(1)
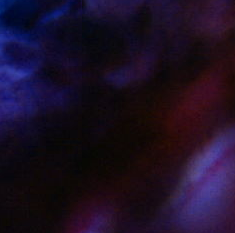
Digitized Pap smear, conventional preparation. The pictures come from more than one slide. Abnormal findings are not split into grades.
Not interpretable.
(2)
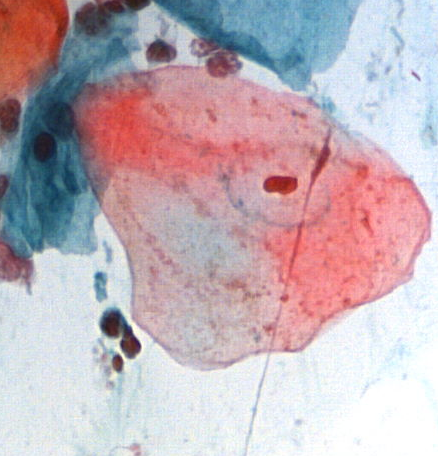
Negative for intraepithelial lesion or malignancy (NILM).
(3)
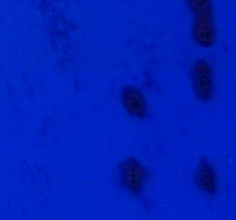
Read as not interpretable.
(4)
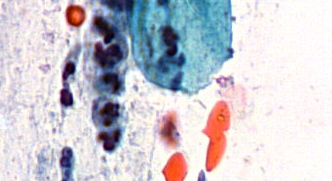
Classified as not interpretable.
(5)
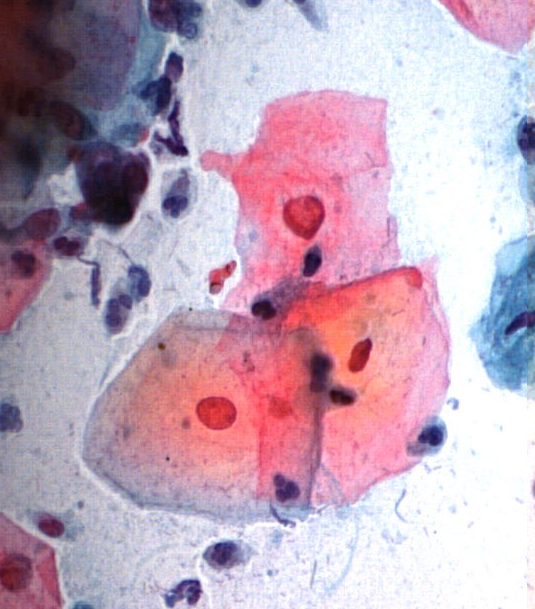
Negative for intraepithelial lesion or malignancy (NILM).